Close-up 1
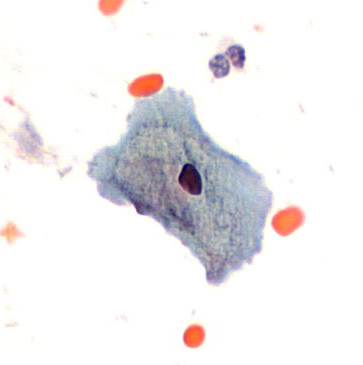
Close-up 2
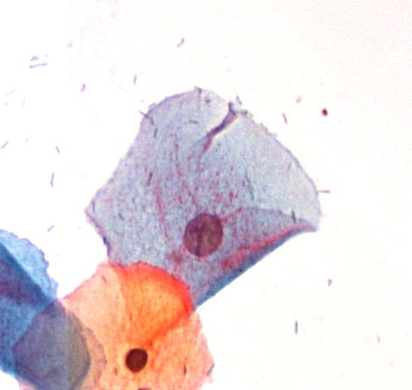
Cervical cytology (conventional smear), Papanicolaou stain.
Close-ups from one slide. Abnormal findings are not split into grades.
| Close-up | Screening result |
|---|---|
| 1 | no epithelial abnormality (NILM) |
| 2 | no epithelial abnormality (NILM) |